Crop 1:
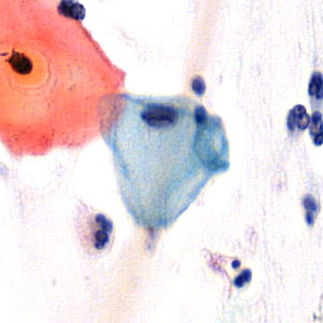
Conventional Pap smear, Papanicolaou stain, scanned with a 20x objective.
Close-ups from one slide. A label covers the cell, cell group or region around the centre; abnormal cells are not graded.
{"screening_result": "normal cells (NILM)"}
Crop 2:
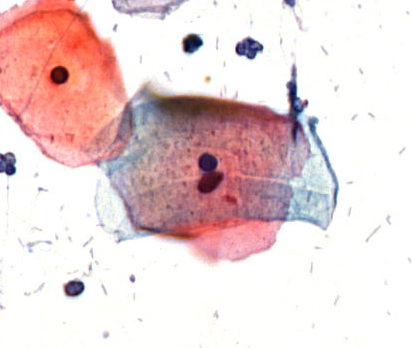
{"screening_result": "normal cells (NILM)"}
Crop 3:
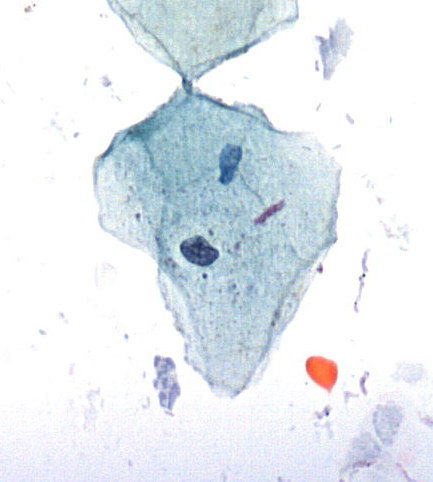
{"screening_result": "normal cells (NILM)"}
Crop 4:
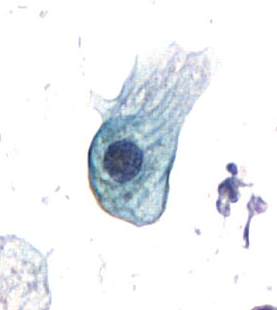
{"screening_result": "normal cells (NILM)"}